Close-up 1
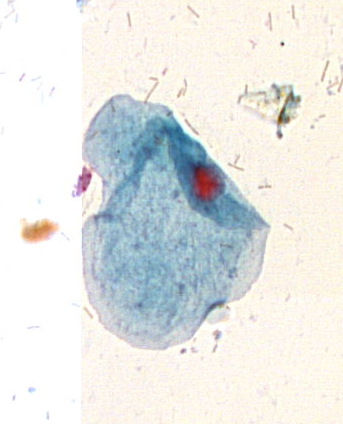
Cervical cytology (conventional smear), Papanicolaou stain.
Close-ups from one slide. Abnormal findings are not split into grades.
{"screening_result": "normal cells (NILM)"}
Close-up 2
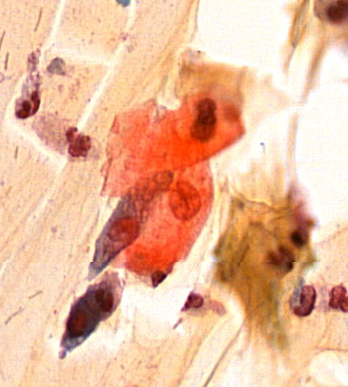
{"screening_result": "abnormal cells (epithelial cell abnormality)"}
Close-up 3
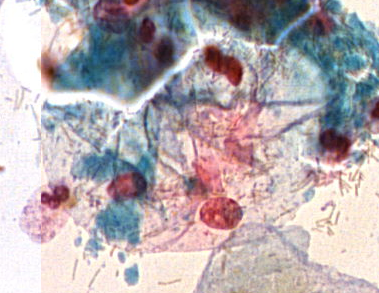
{"screening_result": "not interpretable"}
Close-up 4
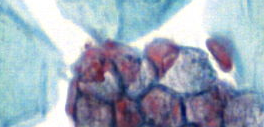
{"screening_result": "normal cells (NILM)"}
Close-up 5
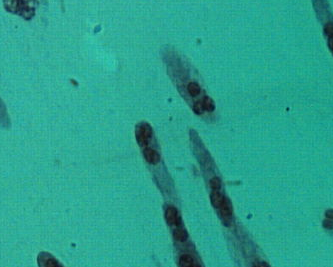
{"screening_result": "normal cells (NILM)"}